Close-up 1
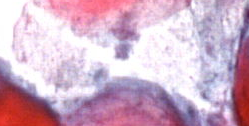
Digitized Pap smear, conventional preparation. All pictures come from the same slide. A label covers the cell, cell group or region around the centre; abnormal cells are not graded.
Read as not suitable for evaluation.
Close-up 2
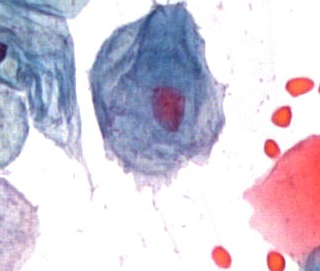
Classified as normal, NILM.